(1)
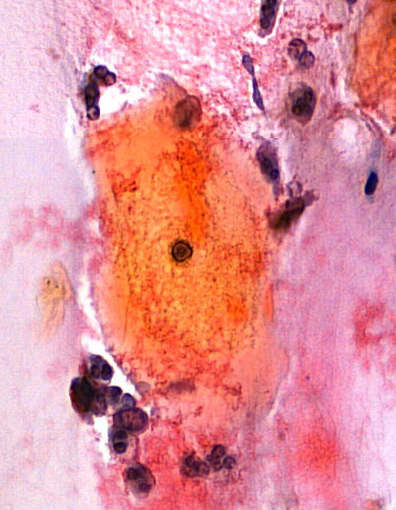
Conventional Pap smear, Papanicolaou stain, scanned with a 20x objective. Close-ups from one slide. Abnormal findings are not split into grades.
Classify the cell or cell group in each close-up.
No epithelial abnormality (NILM).
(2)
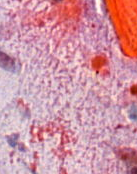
Read as not suitable for evaluation.
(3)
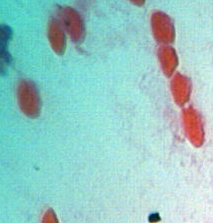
Seen here: not suitable for evaluation.
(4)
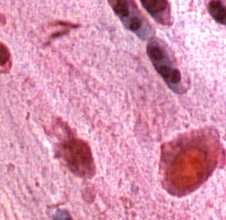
Classified as not suitable for evaluation.
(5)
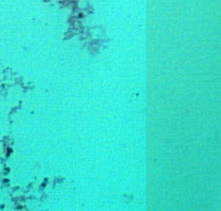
Interpretation: not suitable for evaluation.
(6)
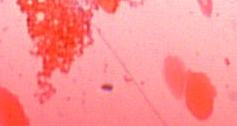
Seen here: not suitable for evaluation.